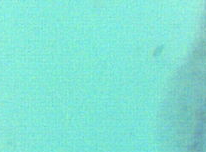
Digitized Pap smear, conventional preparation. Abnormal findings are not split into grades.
Seen here: unsuitable for assessment.